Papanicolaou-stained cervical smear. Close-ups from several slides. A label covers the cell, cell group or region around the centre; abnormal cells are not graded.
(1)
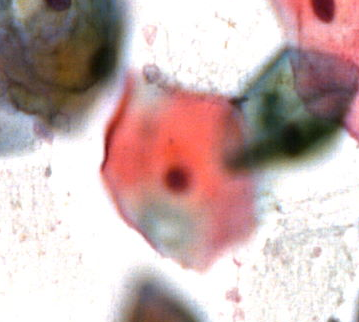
Interpretation: unsuitable for assessment.
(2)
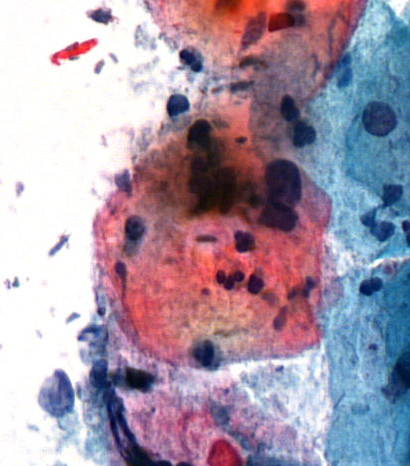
Classified as normal cells (NILM).
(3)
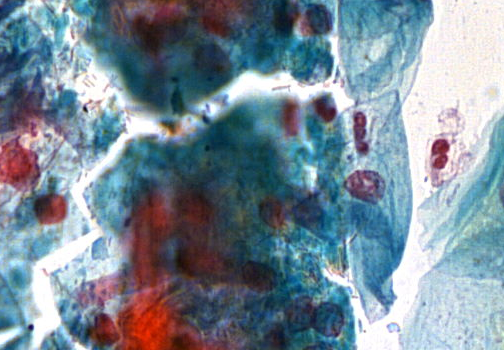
Normal cells (NILM).
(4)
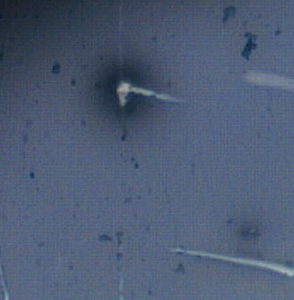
Seen here: unsuitable for assessment.